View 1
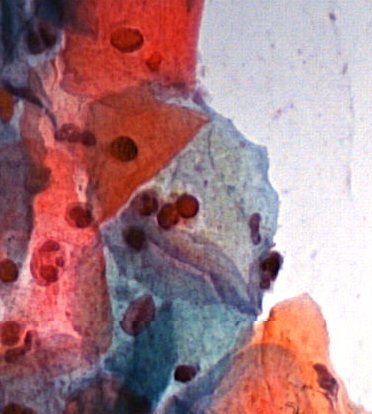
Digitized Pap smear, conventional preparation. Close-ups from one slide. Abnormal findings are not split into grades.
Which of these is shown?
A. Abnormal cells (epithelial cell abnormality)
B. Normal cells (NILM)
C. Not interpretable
B. Normal cells (NILM)
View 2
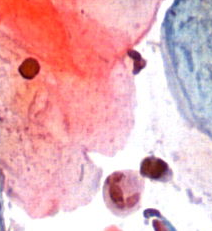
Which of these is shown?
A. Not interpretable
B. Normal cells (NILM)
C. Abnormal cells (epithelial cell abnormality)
B. Normal cells (NILM)
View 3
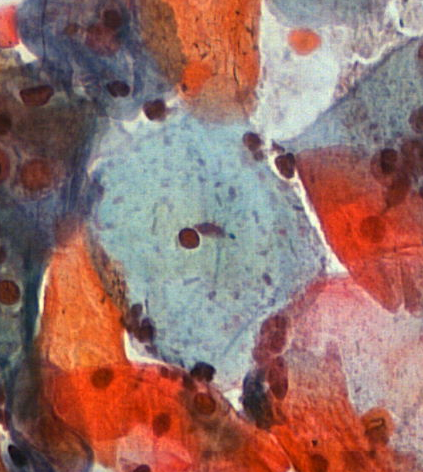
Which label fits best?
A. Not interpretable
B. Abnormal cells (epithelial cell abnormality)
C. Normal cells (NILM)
C. Normal cells (NILM)